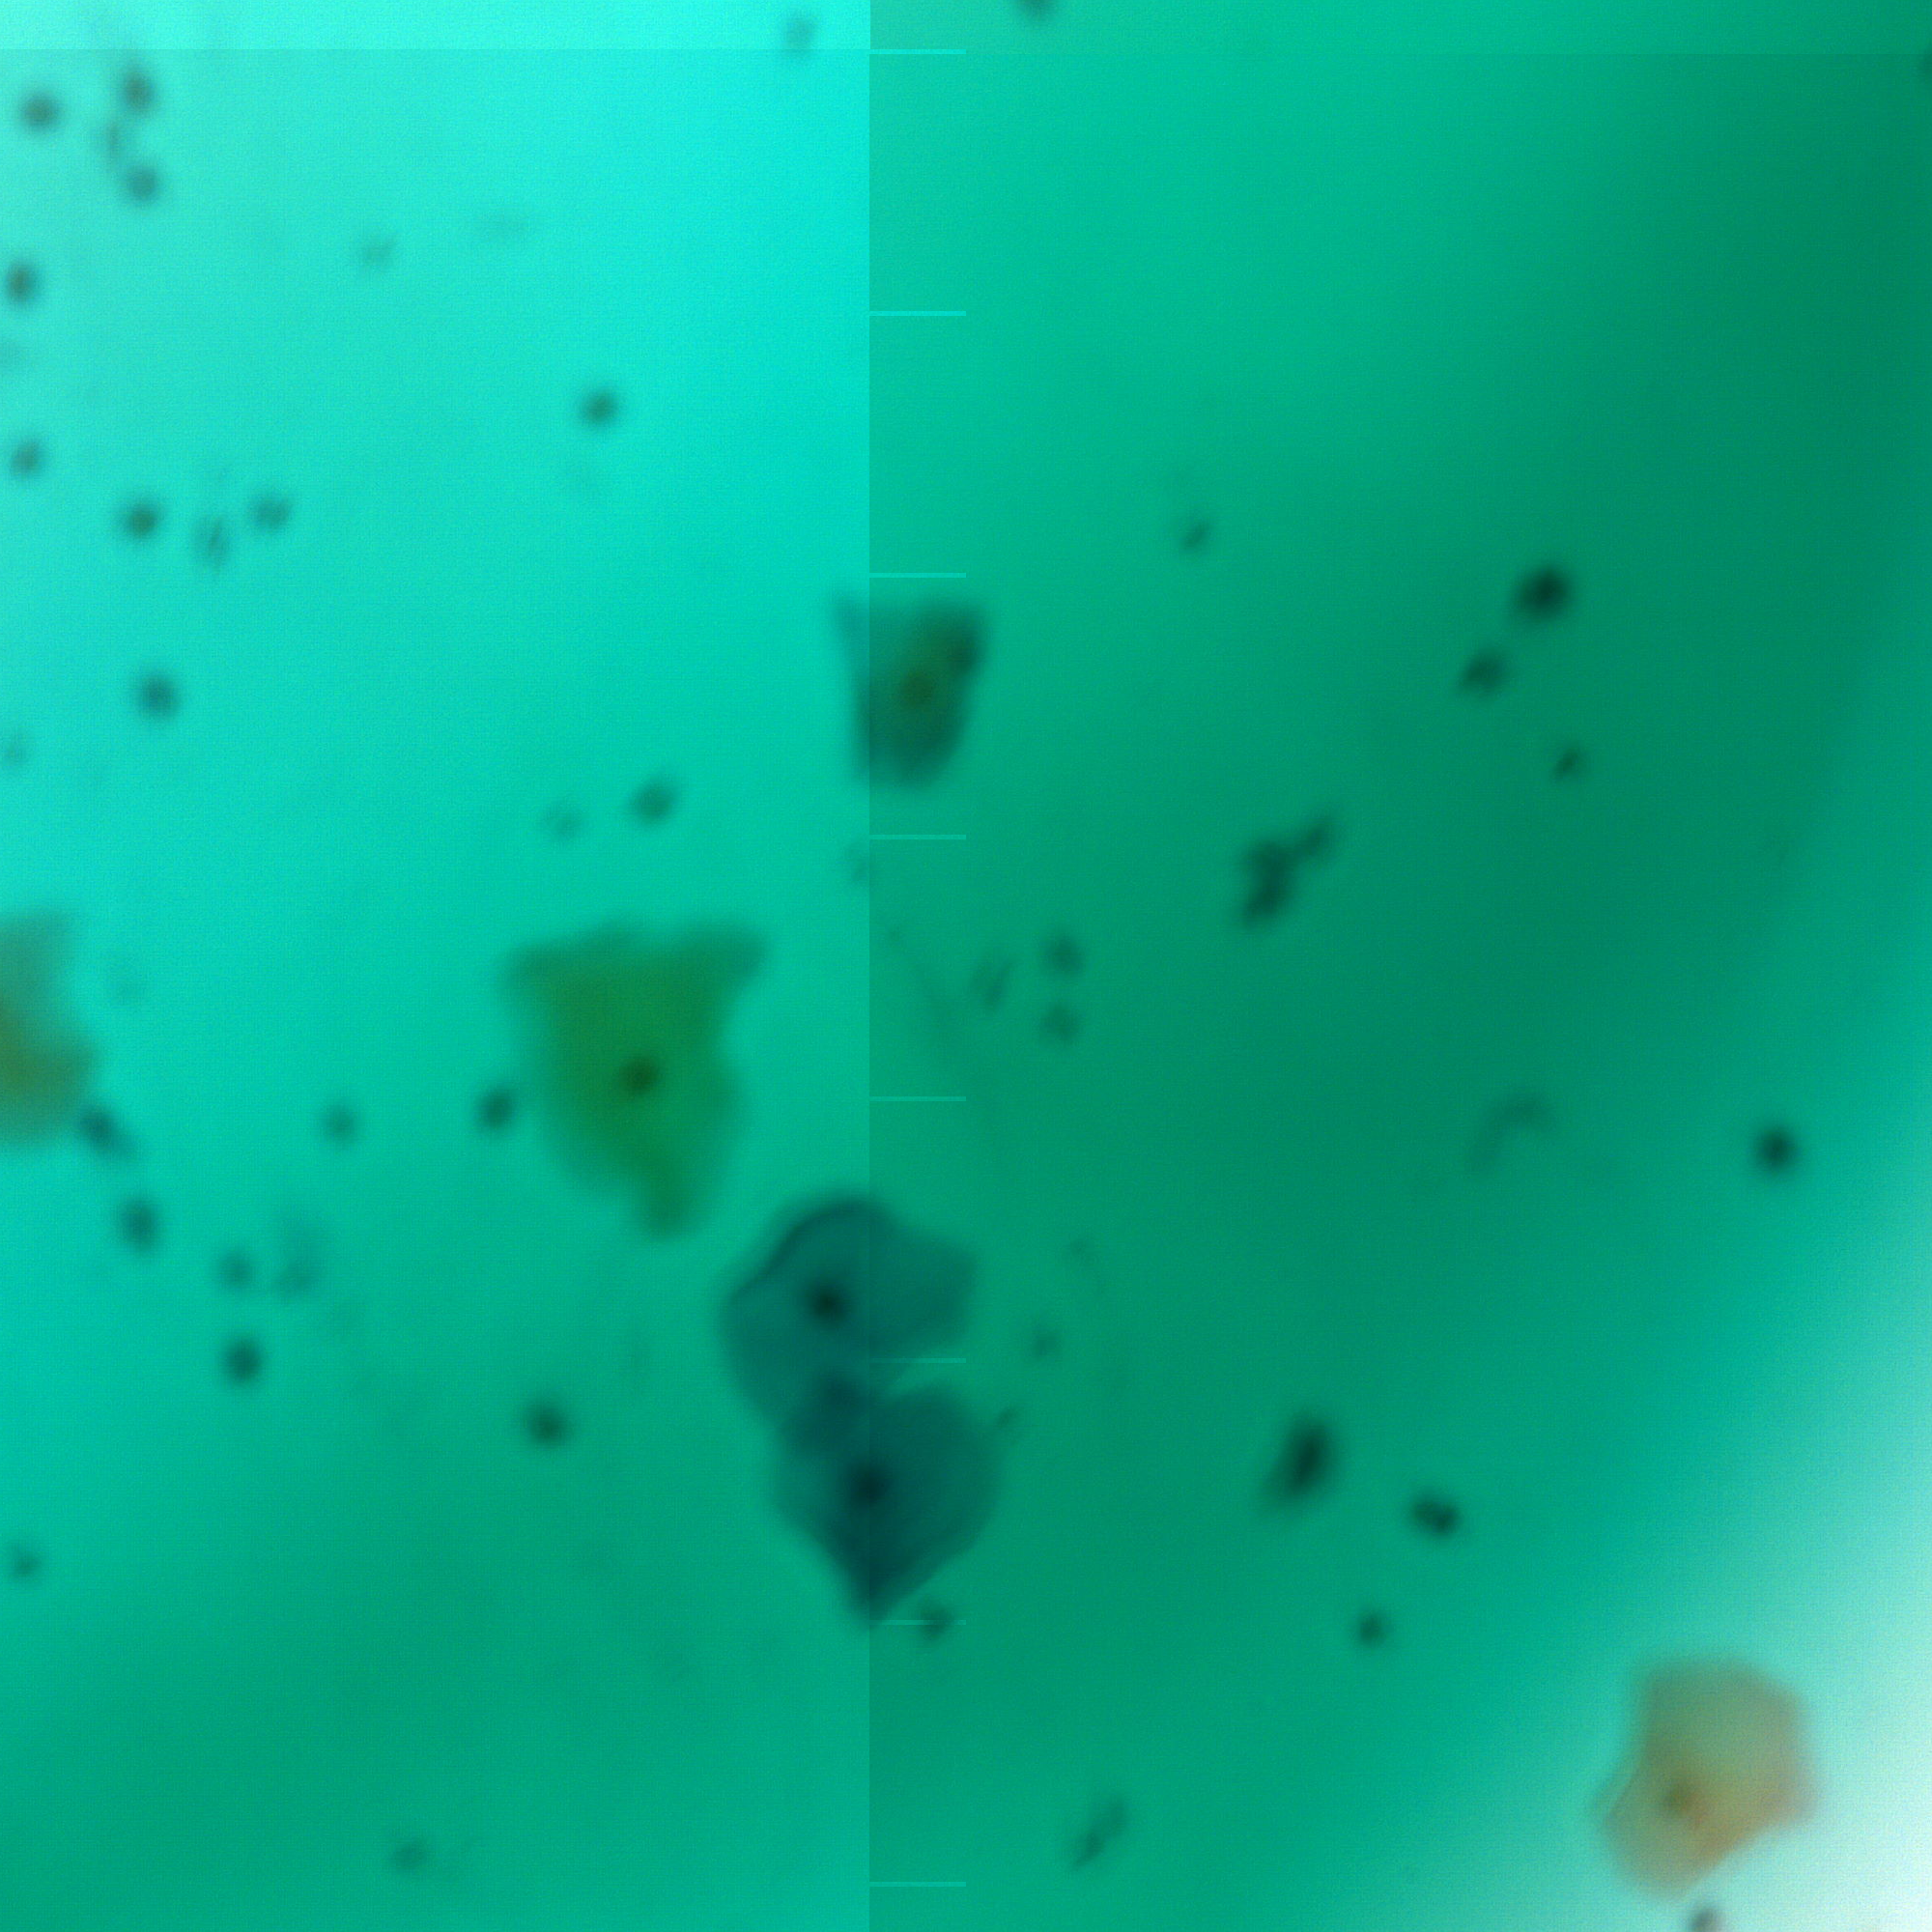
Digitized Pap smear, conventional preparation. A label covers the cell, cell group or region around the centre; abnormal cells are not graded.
{"screening_result": "not interpretable"}